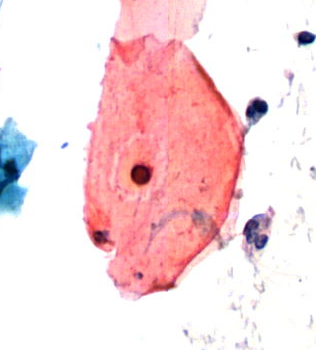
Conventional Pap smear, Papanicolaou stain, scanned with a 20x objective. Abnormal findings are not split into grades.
Read as negative for intraepithelial lesion or malignancy (NILM).